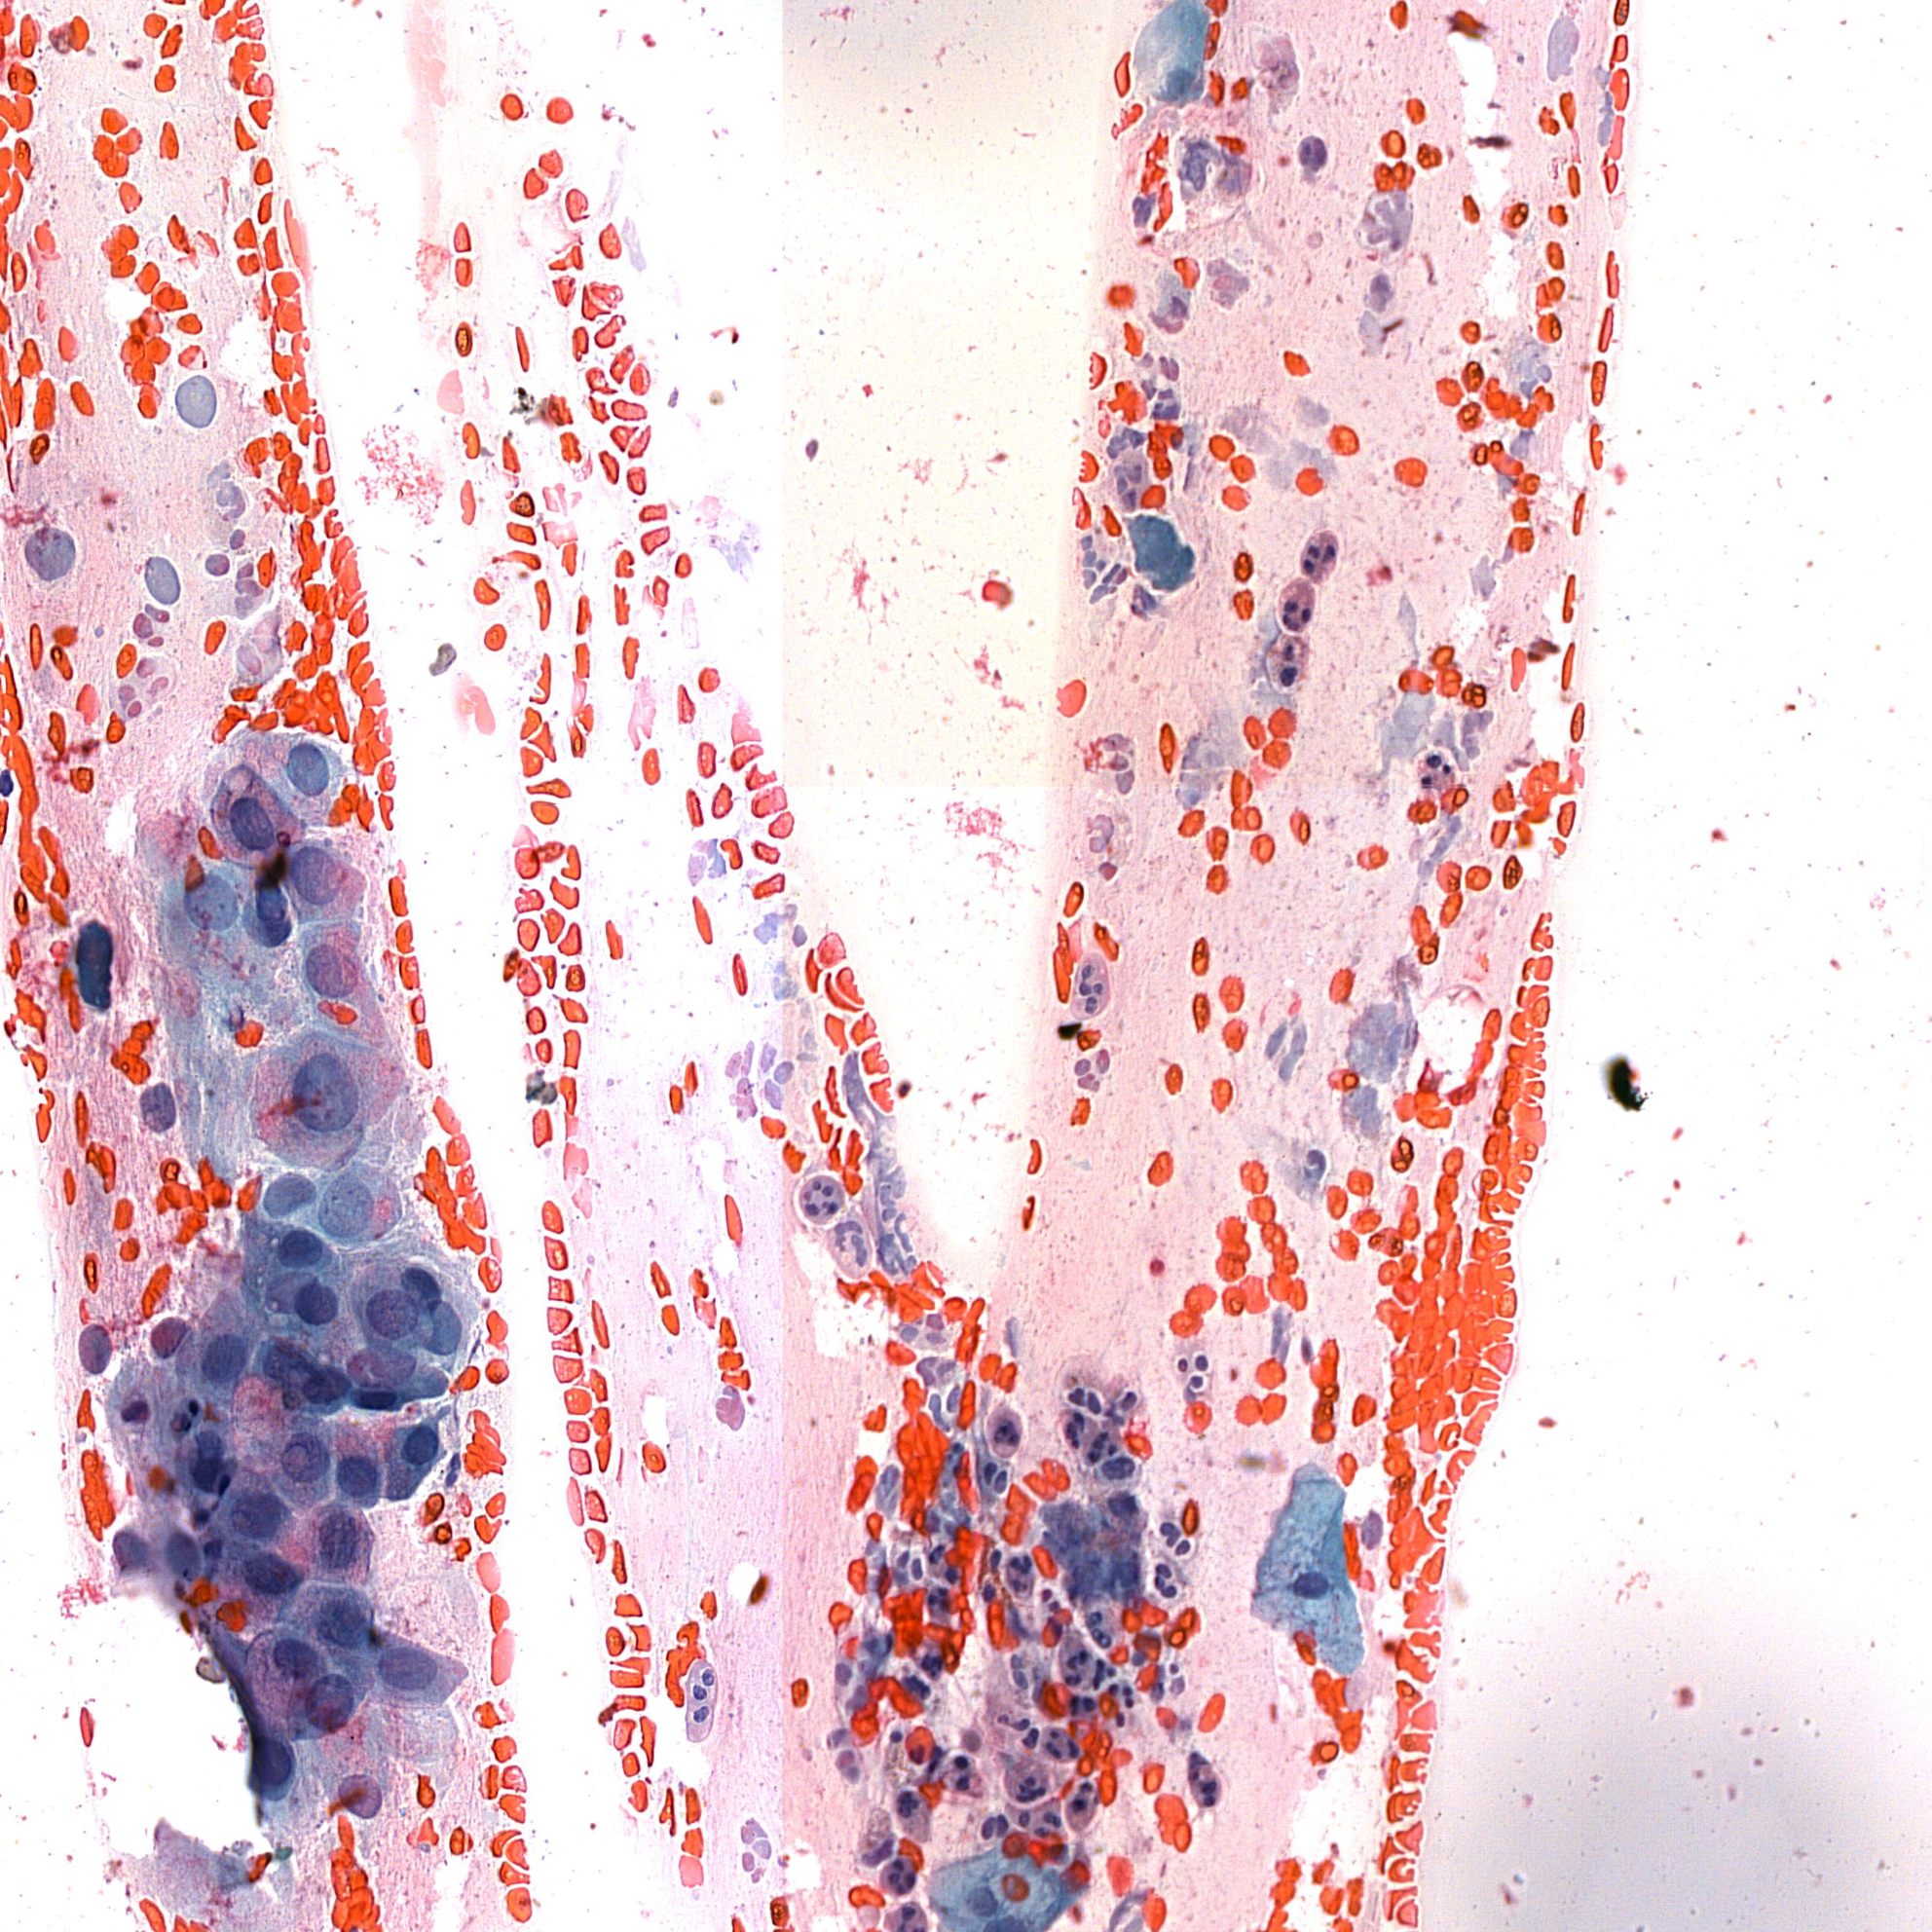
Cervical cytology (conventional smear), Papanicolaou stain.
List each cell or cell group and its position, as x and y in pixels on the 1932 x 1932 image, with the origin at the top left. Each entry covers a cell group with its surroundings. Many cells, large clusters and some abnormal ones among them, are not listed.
Negative for intraepithelial lesion or malignancy (NILM): x=204, y=818; x=356, y=1872